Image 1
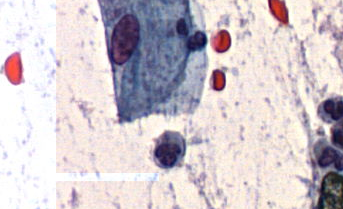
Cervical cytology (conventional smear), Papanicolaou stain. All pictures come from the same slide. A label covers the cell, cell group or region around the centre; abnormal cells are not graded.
Screening result: normal cells (NILM)
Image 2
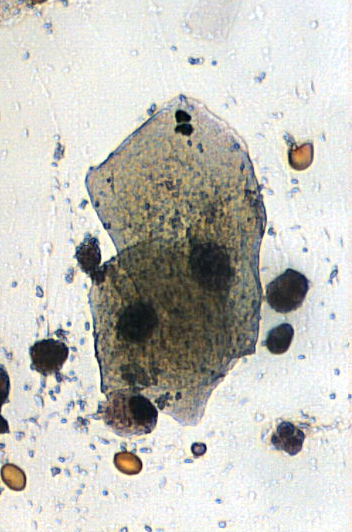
Screening result: not interpretable
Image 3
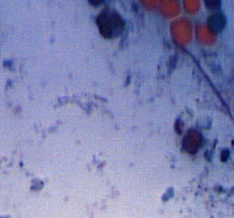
Screening result: not interpretable
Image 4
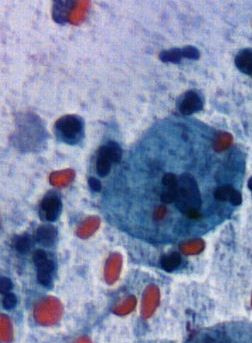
Screening result: normal cells (NILM)